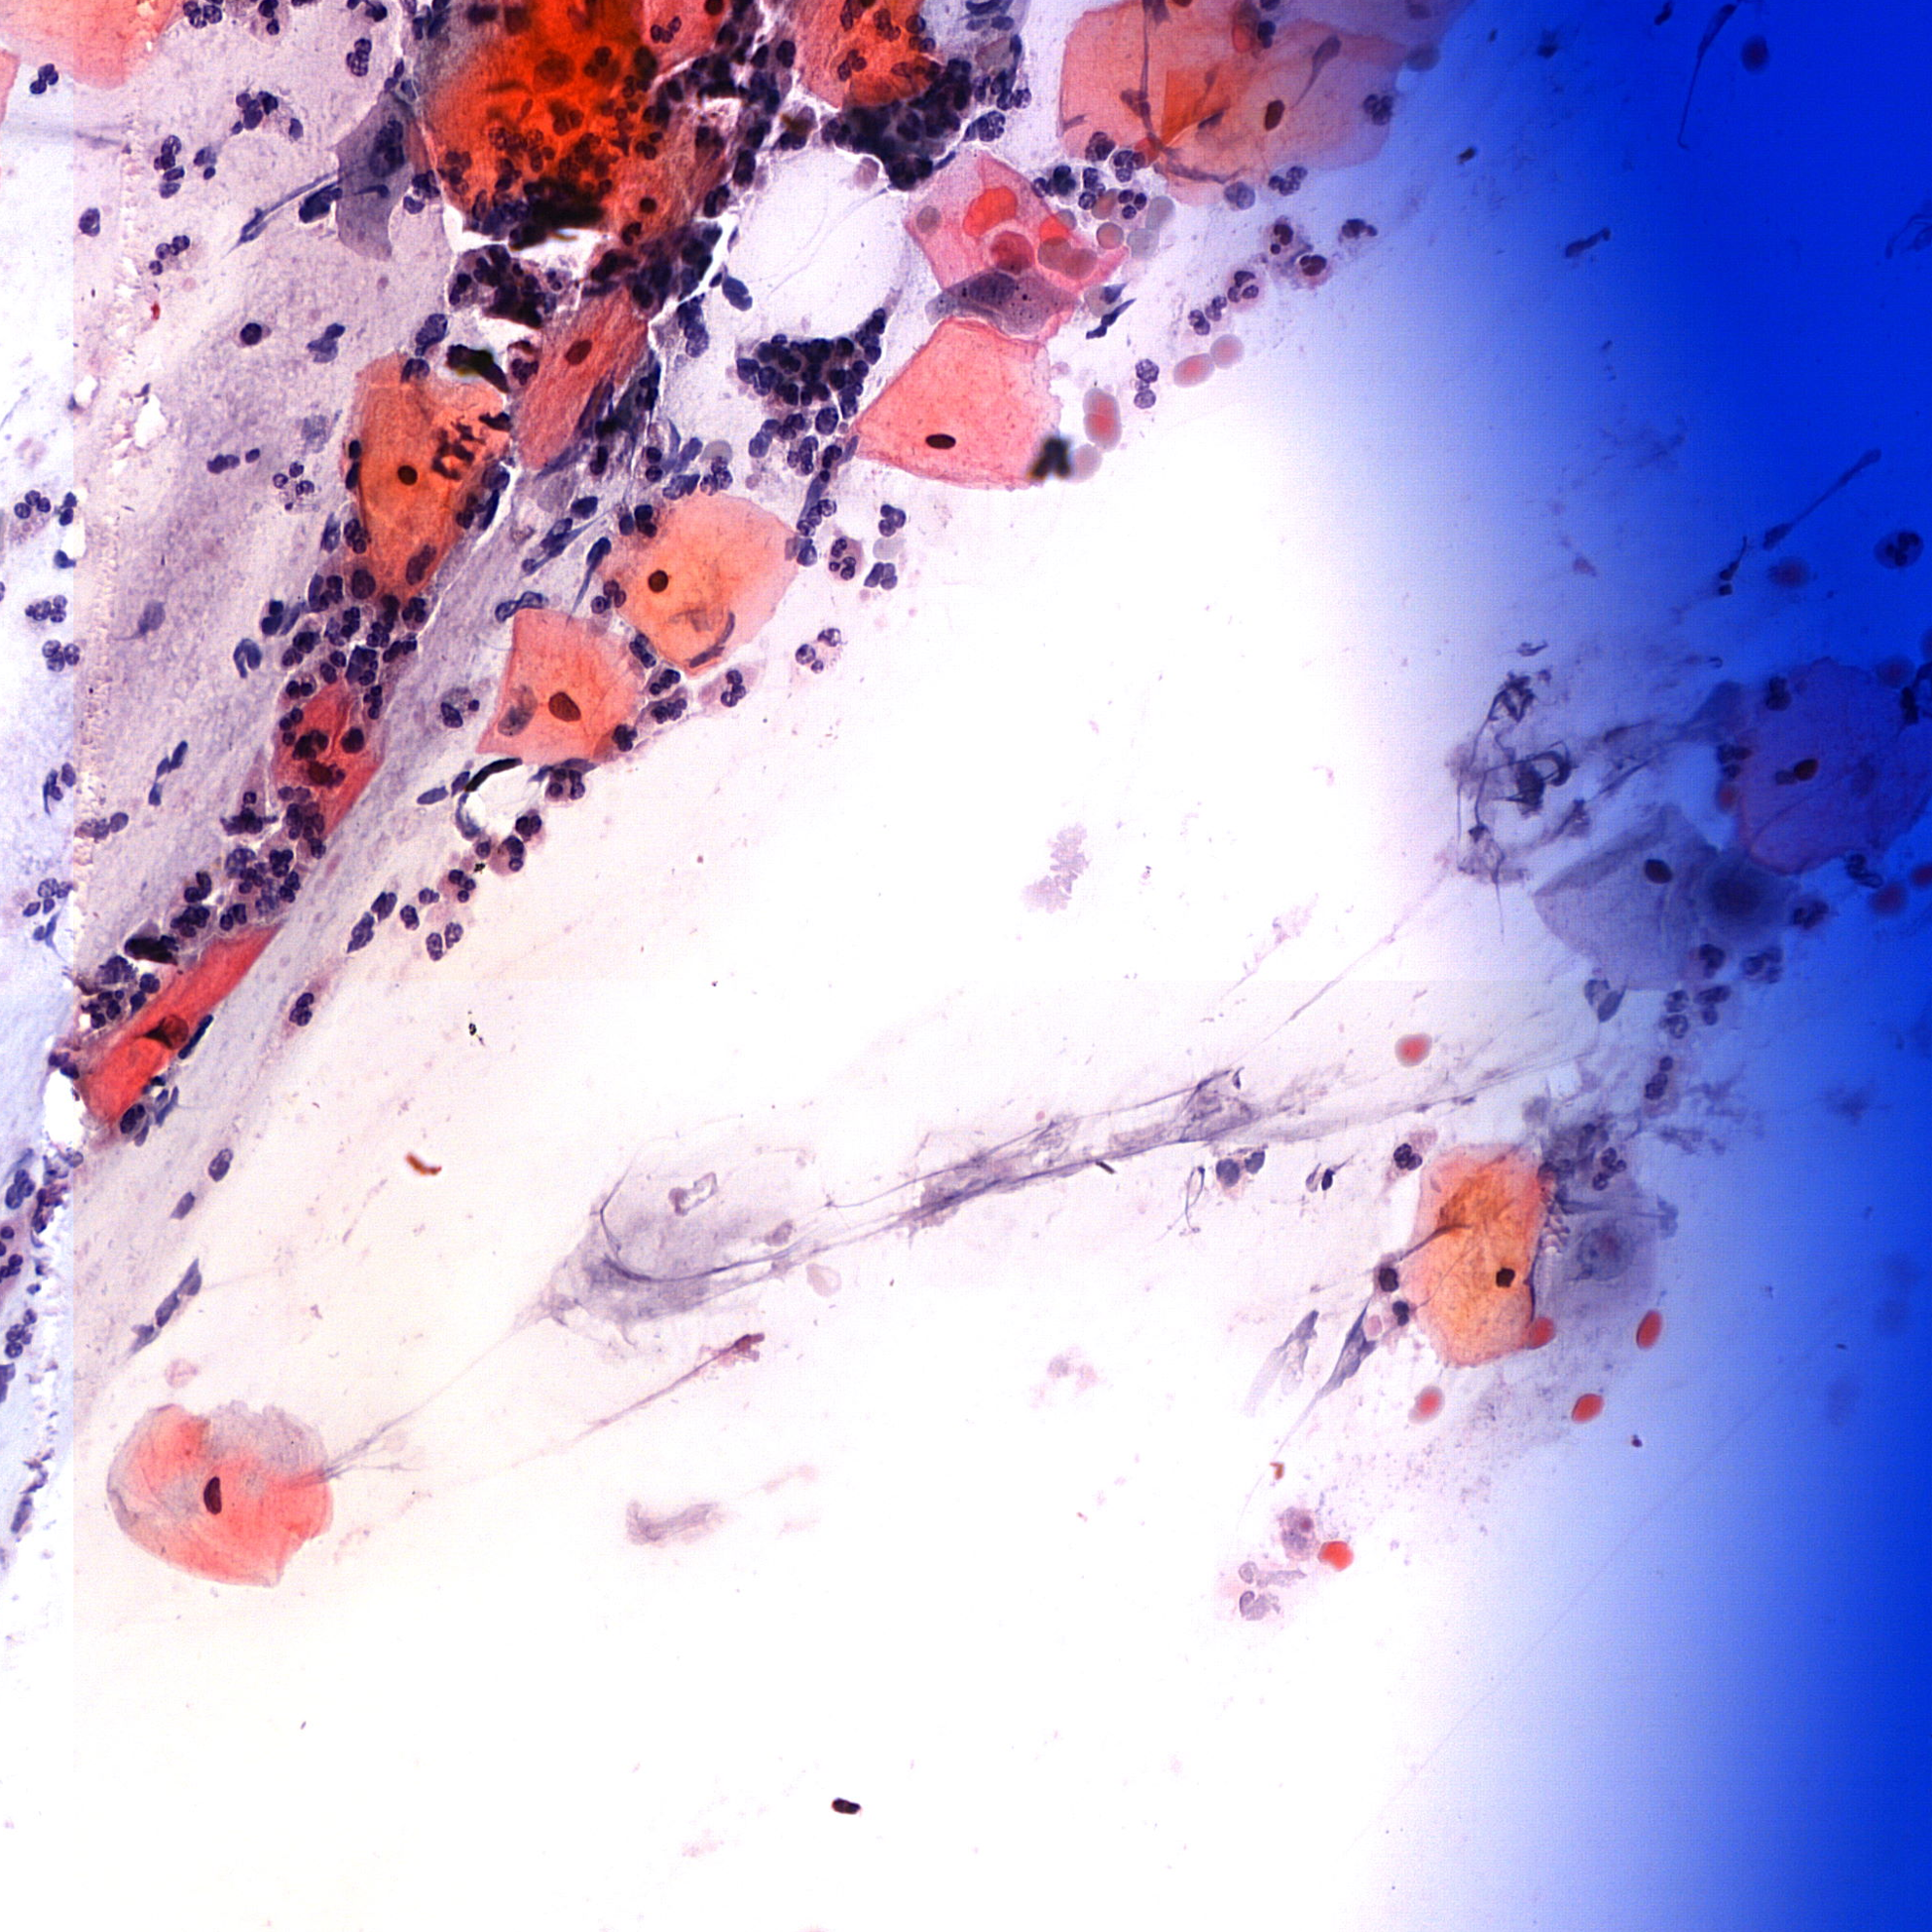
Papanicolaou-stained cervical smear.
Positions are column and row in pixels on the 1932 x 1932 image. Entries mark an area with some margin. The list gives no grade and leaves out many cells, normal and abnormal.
1. Normal, NILM: column 697, row 572
2. Normal, NILM: column 607, row 675
3. Normal, NILM: column 217, row 1490